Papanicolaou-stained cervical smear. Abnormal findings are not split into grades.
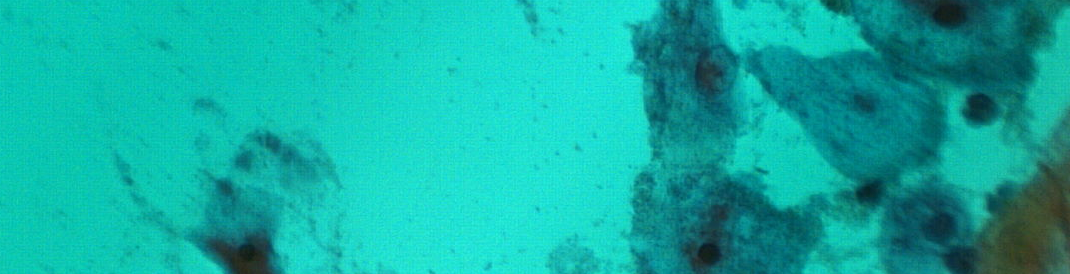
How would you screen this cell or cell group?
Not suitable for evaluation.